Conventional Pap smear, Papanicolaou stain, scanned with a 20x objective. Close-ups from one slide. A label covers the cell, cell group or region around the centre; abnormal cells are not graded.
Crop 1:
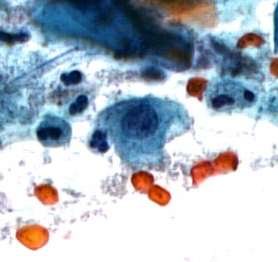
Screening result: no epithelial abnormality (NILM)
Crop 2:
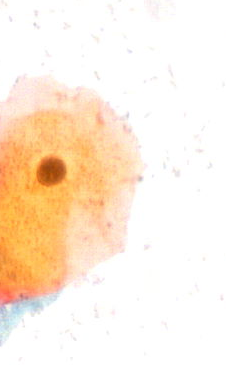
Screening result: no epithelial abnormality (NILM)
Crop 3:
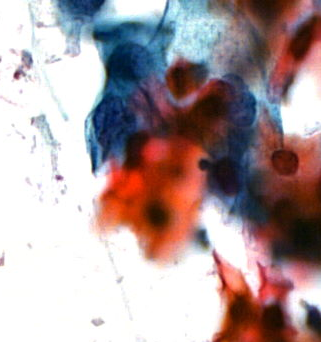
Screening result: abnormal cells (epithelial cell abnormality)
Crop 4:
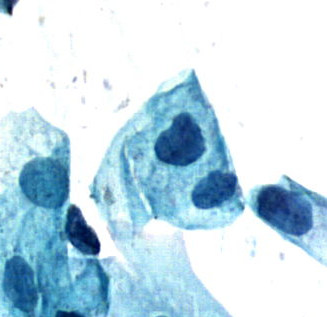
Screening result: abnormal cells (epithelial cell abnormality)
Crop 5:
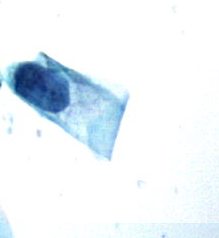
Screening result: abnormal cells (epithelial cell abnormality)